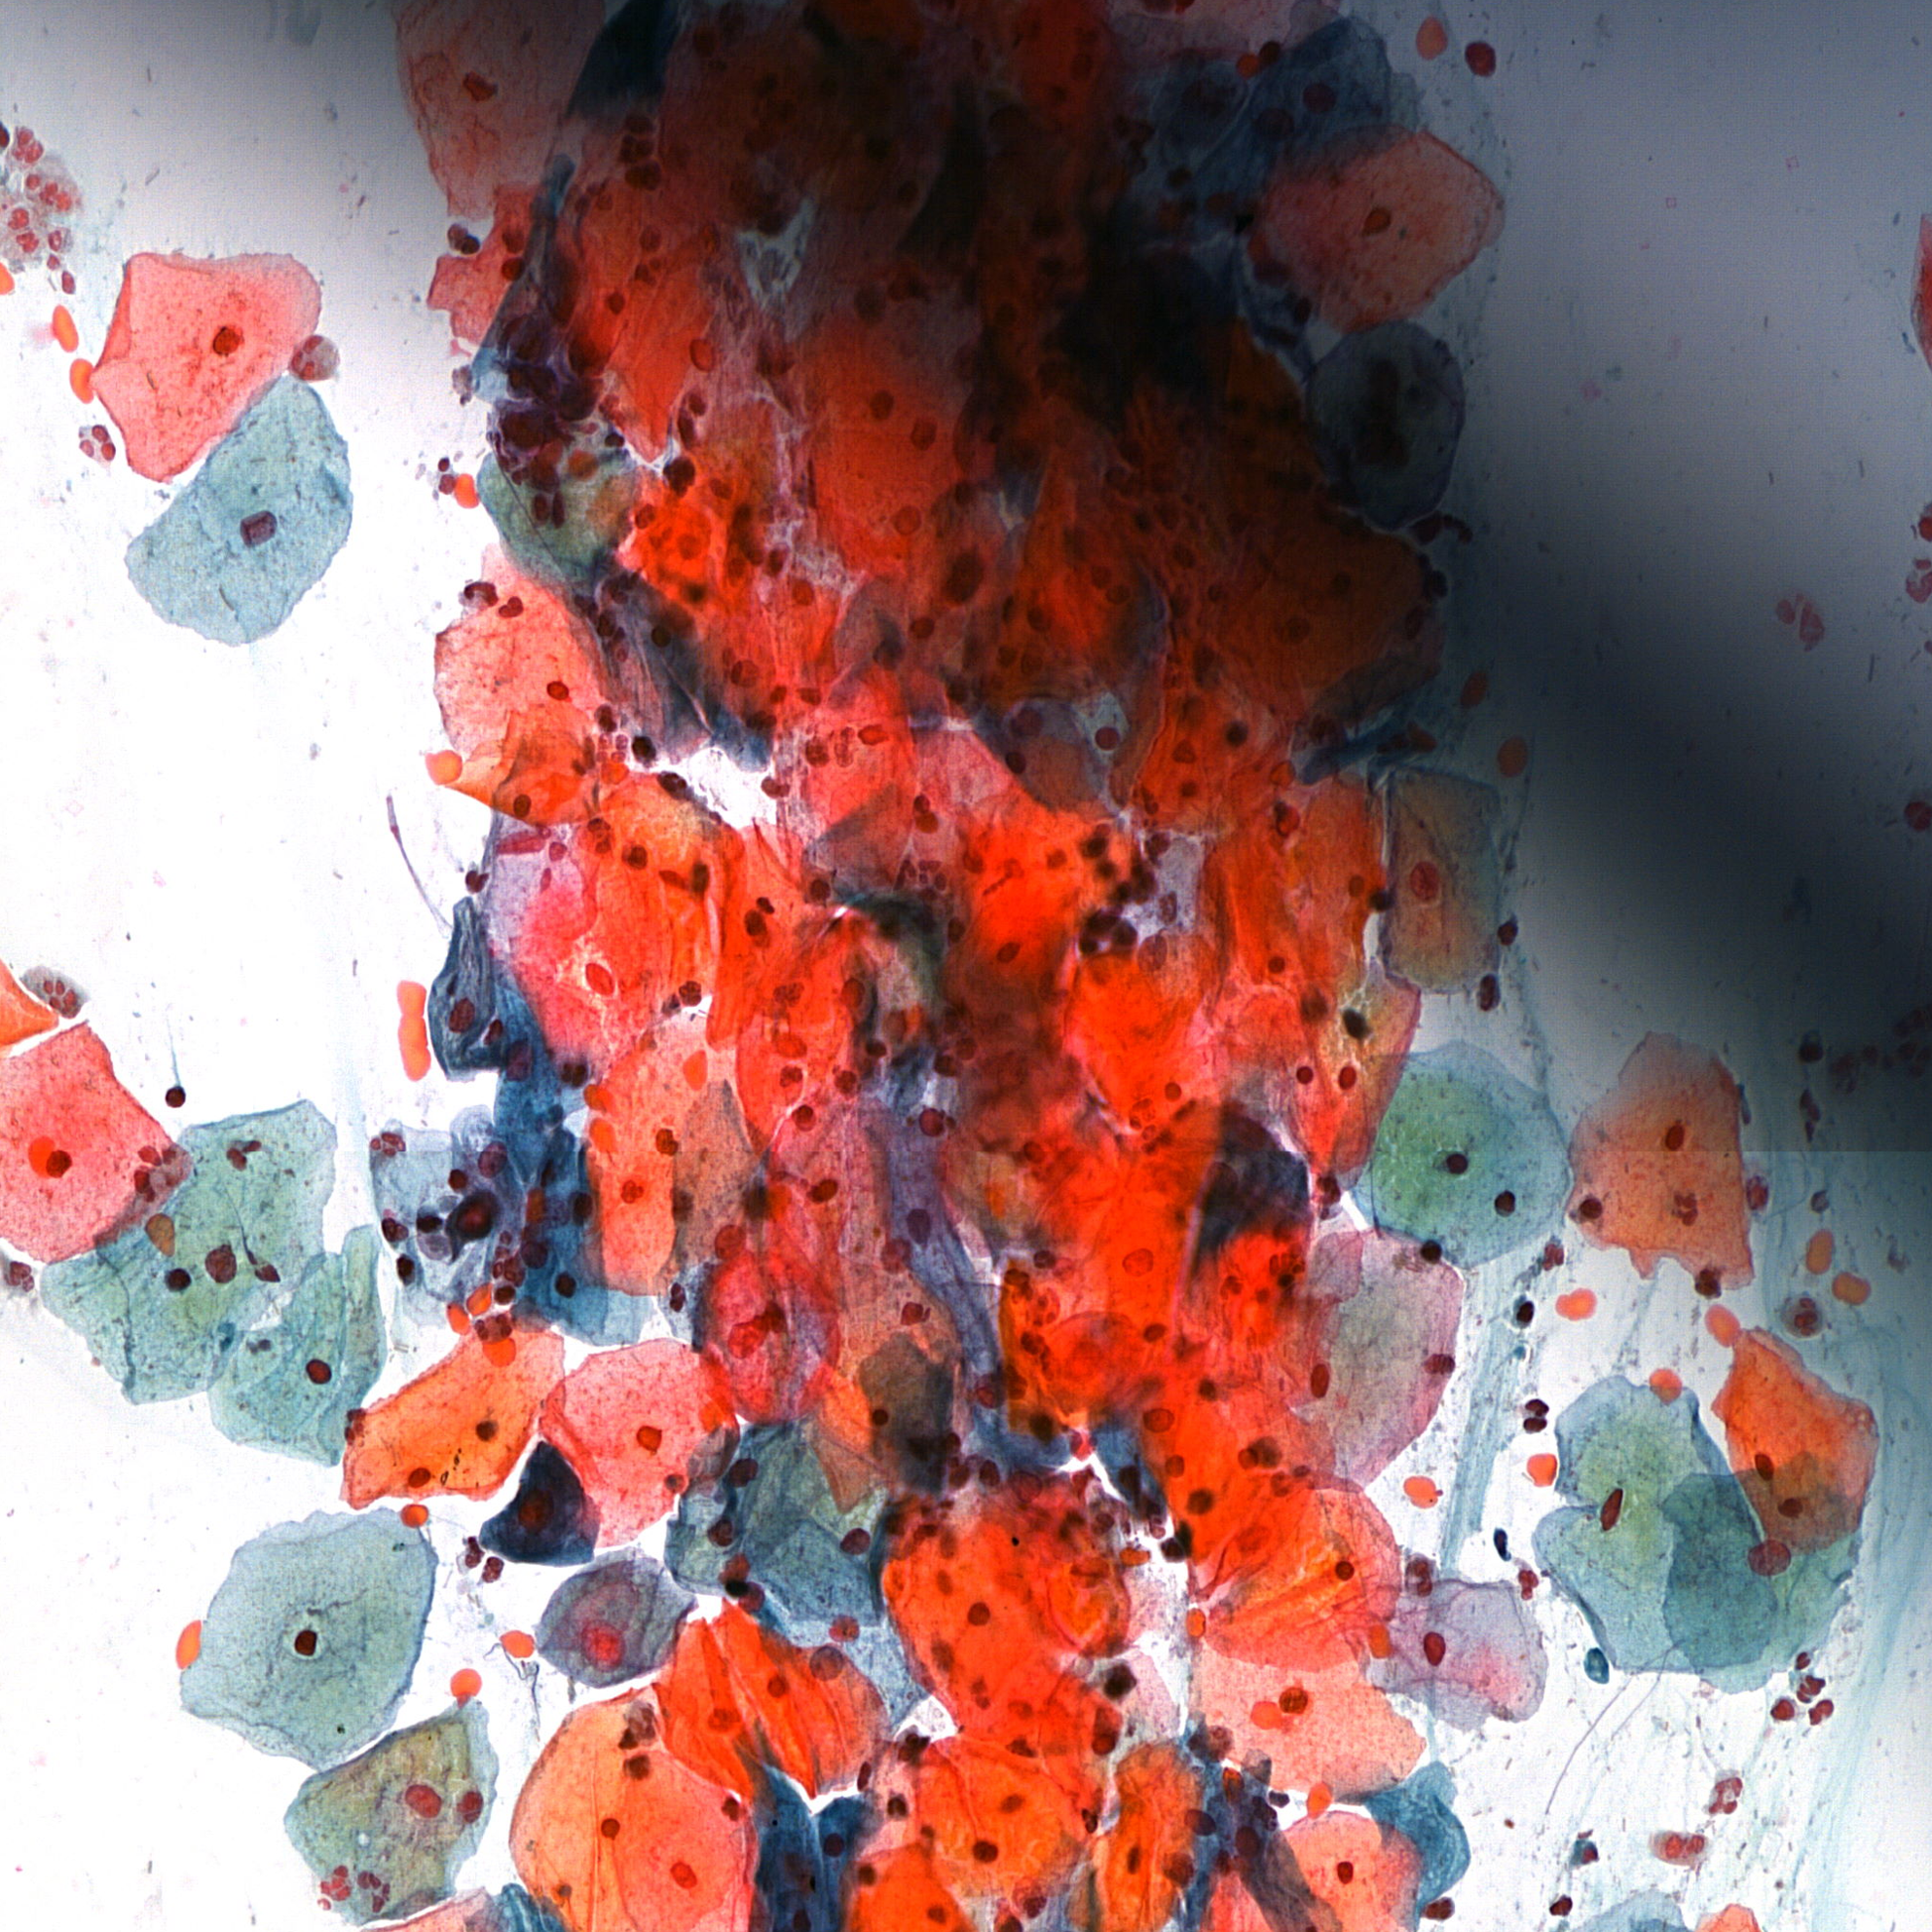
Papanicolaou-stained cervical smear.
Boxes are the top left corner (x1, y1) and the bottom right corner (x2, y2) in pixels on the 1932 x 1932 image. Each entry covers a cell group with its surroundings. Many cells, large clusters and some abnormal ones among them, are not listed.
Abnormal epithelial cells: x1=450, y1=1475, x2=783, y2=1774
Normal cells (NILM): x1=40, y1=279, x2=441, y2=733; x1=1284, y1=1469, x2=1639, y2=1816